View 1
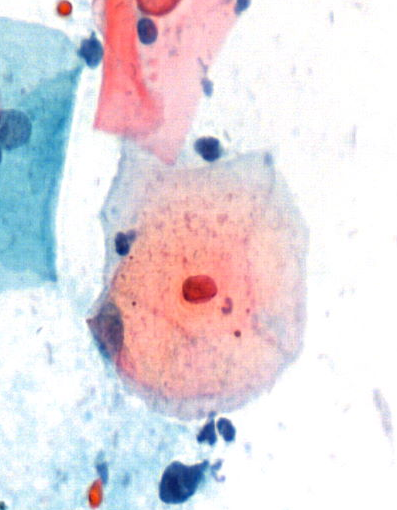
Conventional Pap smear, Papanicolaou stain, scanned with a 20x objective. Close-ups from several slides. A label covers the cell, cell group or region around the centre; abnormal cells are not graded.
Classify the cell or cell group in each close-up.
Read as negative for intraepithelial lesion or malignancy (NILM).
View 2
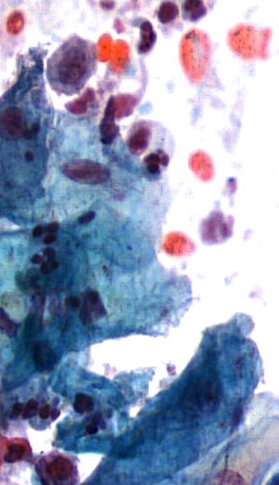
Read as negative for intraepithelial lesion or malignancy (NILM).
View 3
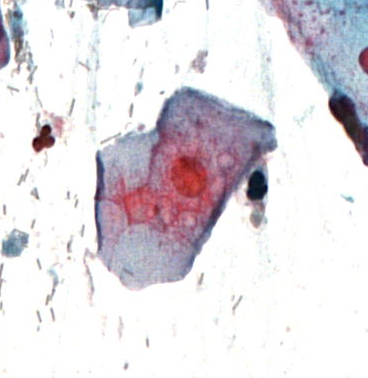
Read as negative for intraepithelial lesion or malignancy (NILM).
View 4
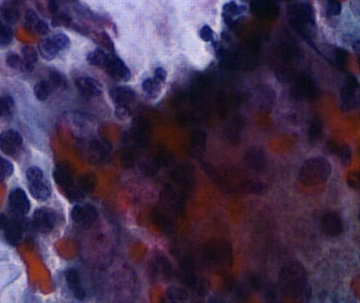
Seen here: not interpretable.